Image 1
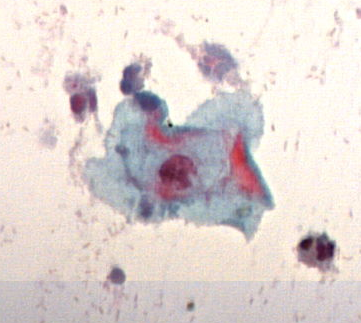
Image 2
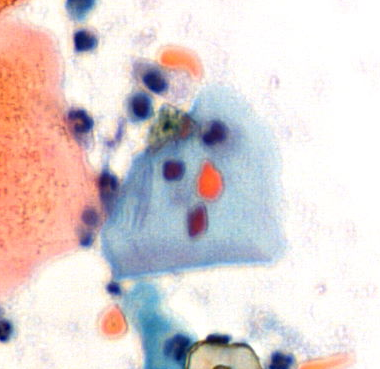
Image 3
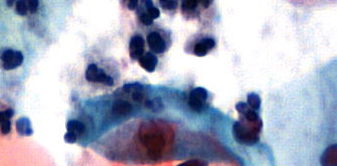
Conventional Pap smear, Papanicolaou stain, scanned with a 20x objective.
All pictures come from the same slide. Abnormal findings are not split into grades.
Image 1: normal, NILM
Image 2: not suitable for evaluation
Image 3: not suitable for evaluation